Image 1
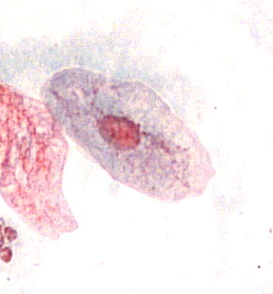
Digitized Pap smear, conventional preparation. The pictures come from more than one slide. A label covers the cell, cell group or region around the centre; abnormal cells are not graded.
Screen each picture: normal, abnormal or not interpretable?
Seen here: abnormal epithelial cells.
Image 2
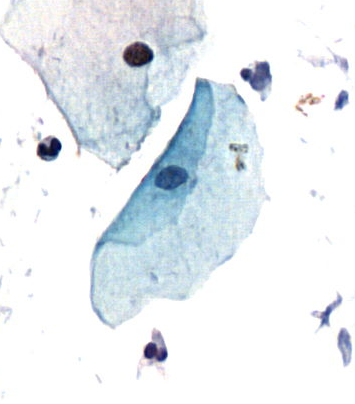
No epithelial abnormality (NILM).
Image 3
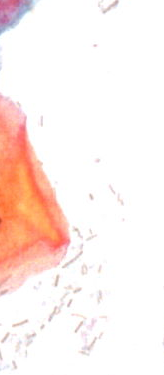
Read as not suitable for evaluation.
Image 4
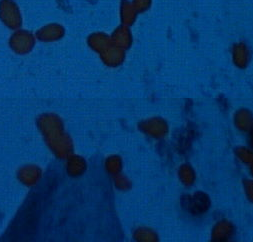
Seen here: not suitable for evaluation.
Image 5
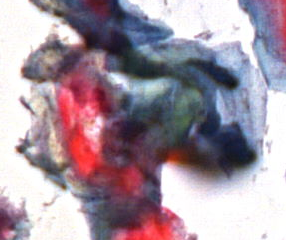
Seen here: not suitable for evaluation.